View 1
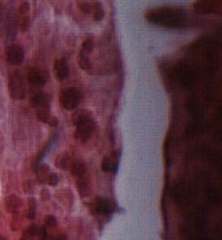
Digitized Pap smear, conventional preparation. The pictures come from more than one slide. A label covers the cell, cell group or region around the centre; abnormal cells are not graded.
Screening result: not suitable for evaluation
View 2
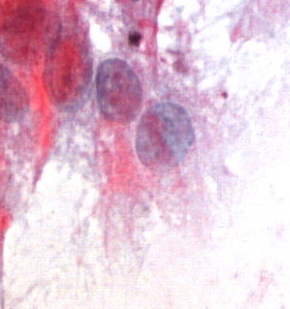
Screening result: abnormal epithelial cells
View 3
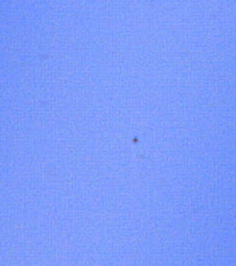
Screening result: not suitable for evaluation